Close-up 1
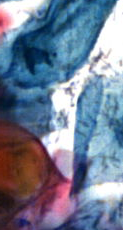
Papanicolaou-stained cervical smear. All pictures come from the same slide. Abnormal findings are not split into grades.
Screening result: unsuitable for assessment
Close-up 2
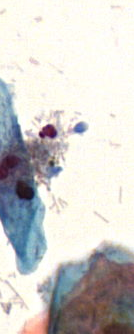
Screening result: unsuitable for assessment
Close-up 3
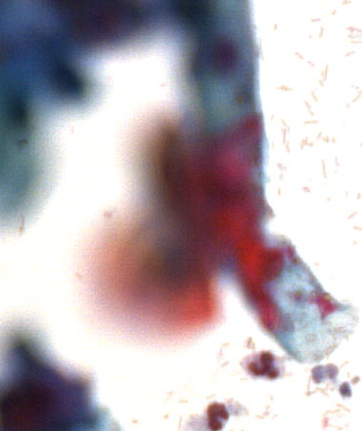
Screening result: unsuitable for assessment
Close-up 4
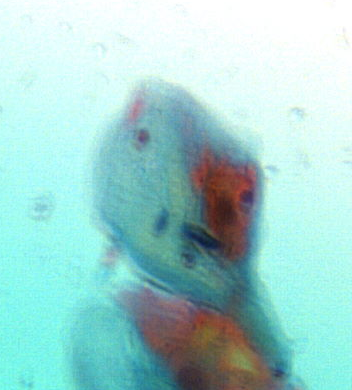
Screening result: unsuitable for assessment
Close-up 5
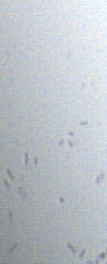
Screening result: unsuitable for assessment